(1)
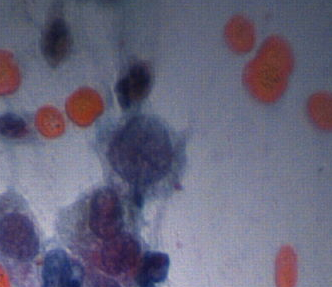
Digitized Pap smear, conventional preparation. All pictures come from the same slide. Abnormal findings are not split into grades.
Screening result: epithelial cell abnormality
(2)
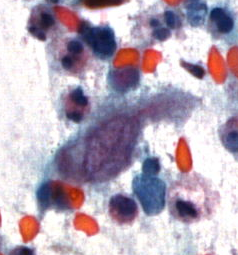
Screening result: epithelial cell abnormality